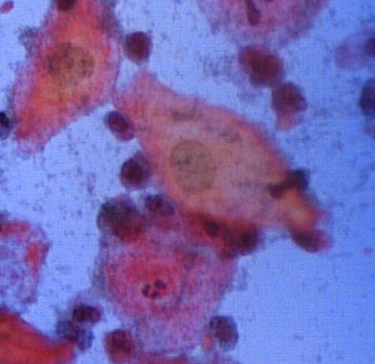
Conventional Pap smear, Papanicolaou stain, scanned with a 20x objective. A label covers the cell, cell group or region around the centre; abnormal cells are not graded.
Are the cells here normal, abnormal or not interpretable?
Read as not interpretable.